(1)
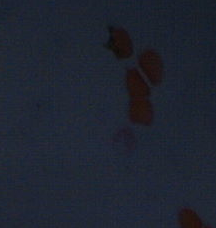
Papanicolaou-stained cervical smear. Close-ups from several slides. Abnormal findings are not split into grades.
Read as unsuitable for assessment.
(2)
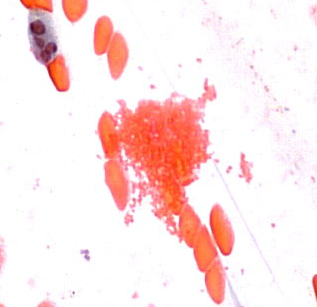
Classified as unsuitable for assessment.
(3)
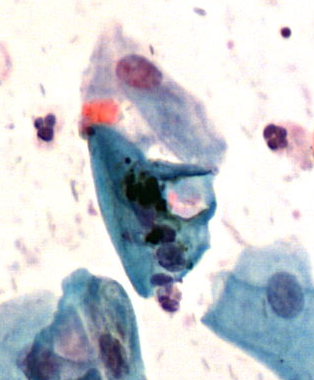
Interpretation: no epithelial abnormality (NILM).